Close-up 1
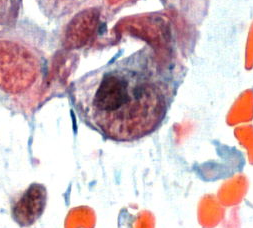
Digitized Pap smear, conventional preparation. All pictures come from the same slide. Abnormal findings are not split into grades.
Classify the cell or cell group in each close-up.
Abnormal epithelial cells.
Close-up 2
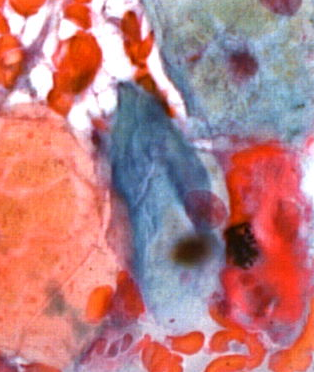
Interpretation: no epithelial abnormality (NILM).
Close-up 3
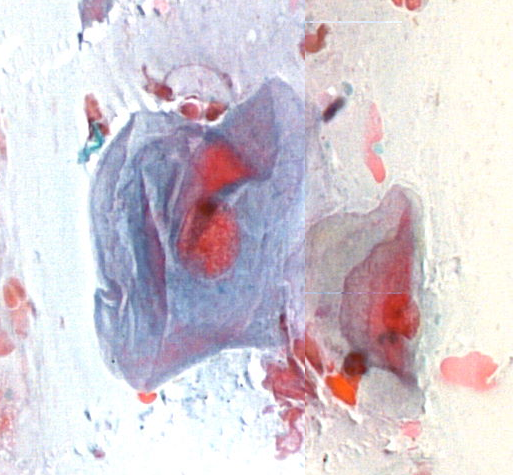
Read as abnormal epithelial cells.
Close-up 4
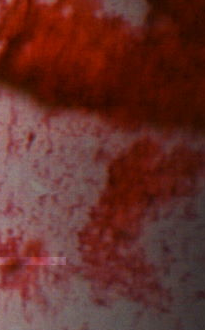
Not suitable for evaluation.
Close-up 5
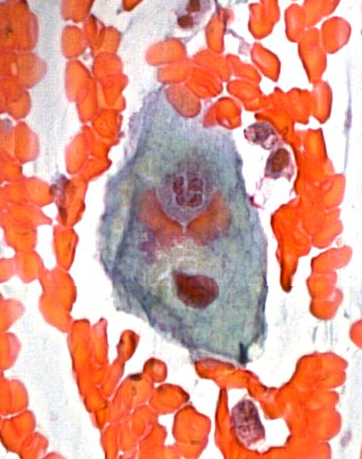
No epithelial abnormality (NILM).